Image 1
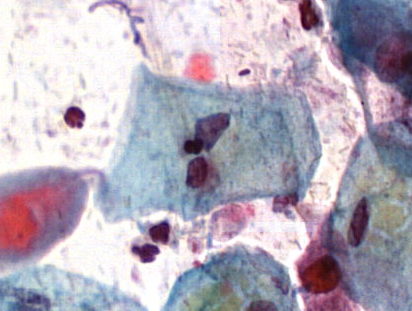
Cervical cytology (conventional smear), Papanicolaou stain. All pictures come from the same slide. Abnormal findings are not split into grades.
Read as negative for intraepithelial lesion or malignancy (NILM).
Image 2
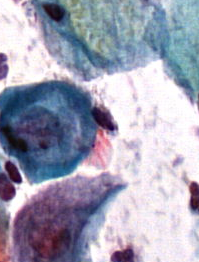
Classified as abnormal epithelial cells.
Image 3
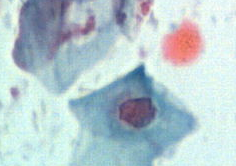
Interpretation: negative for intraepithelial lesion or malignancy (NILM).